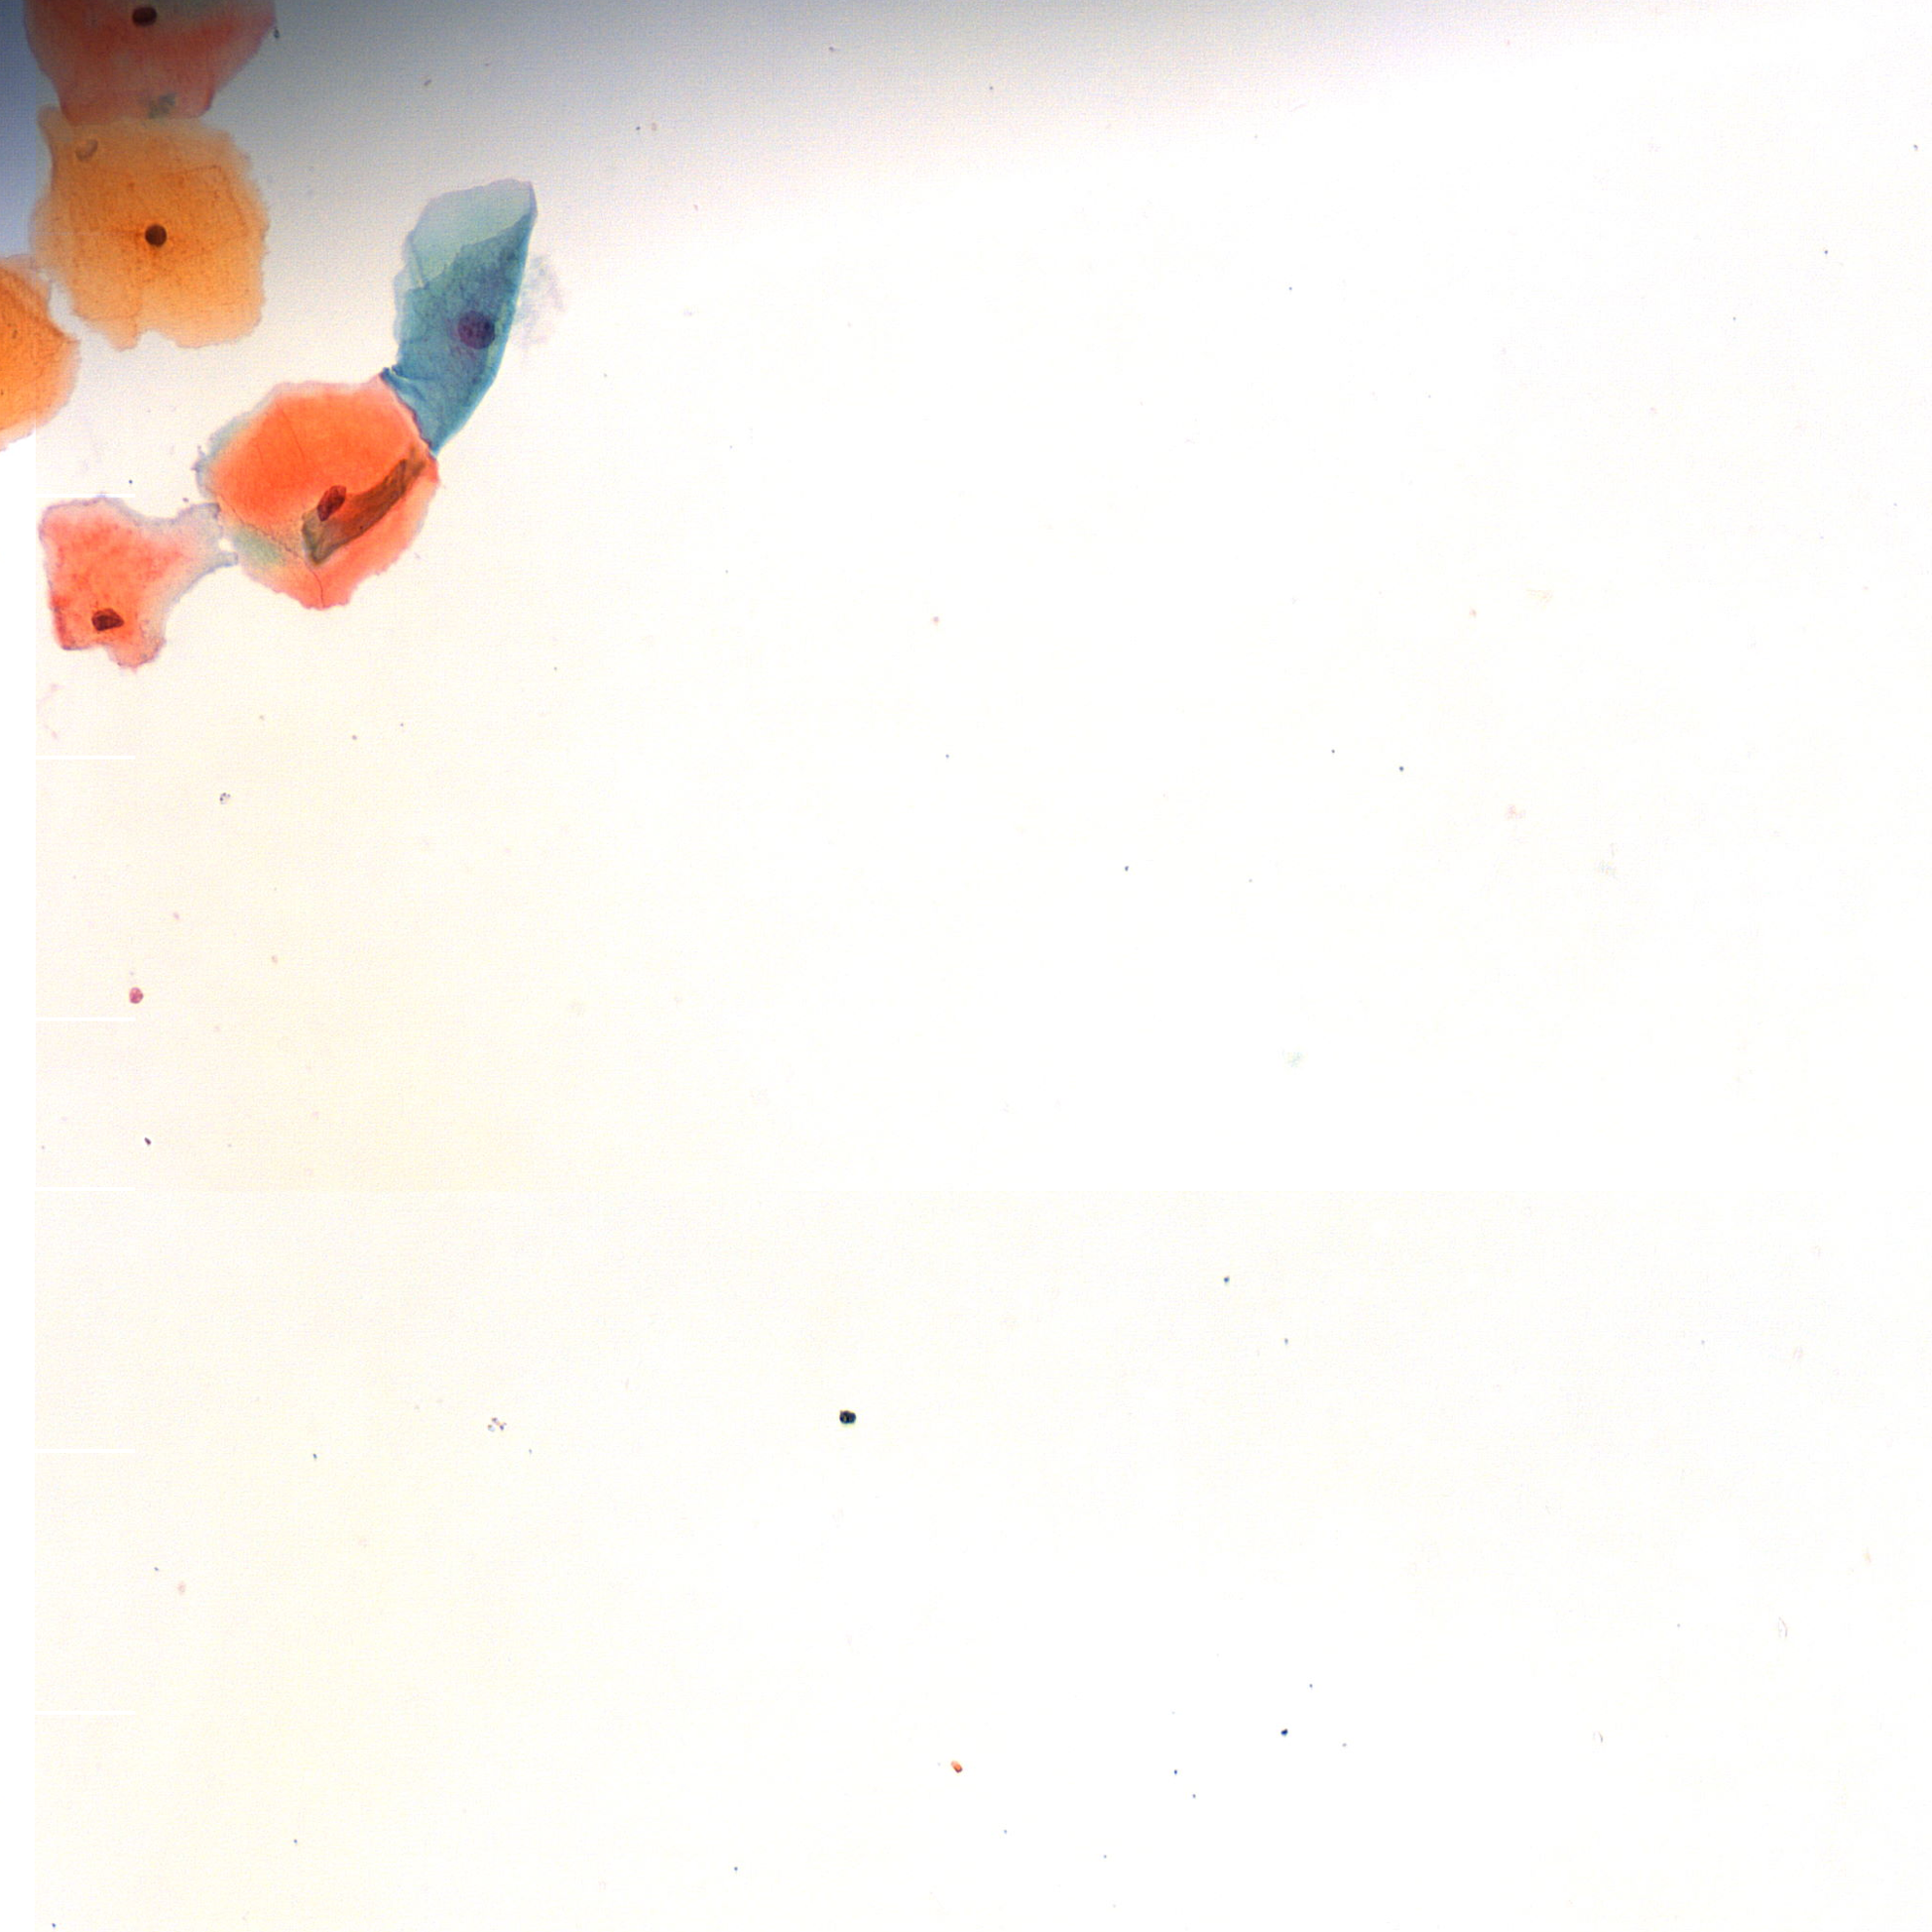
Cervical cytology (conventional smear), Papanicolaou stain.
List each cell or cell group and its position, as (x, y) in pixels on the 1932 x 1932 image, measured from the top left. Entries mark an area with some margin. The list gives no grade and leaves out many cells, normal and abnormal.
Negative for intraepithelial lesion or malignancy (NILM): (208, 206); (461, 303); (38, 347); (106, 583)